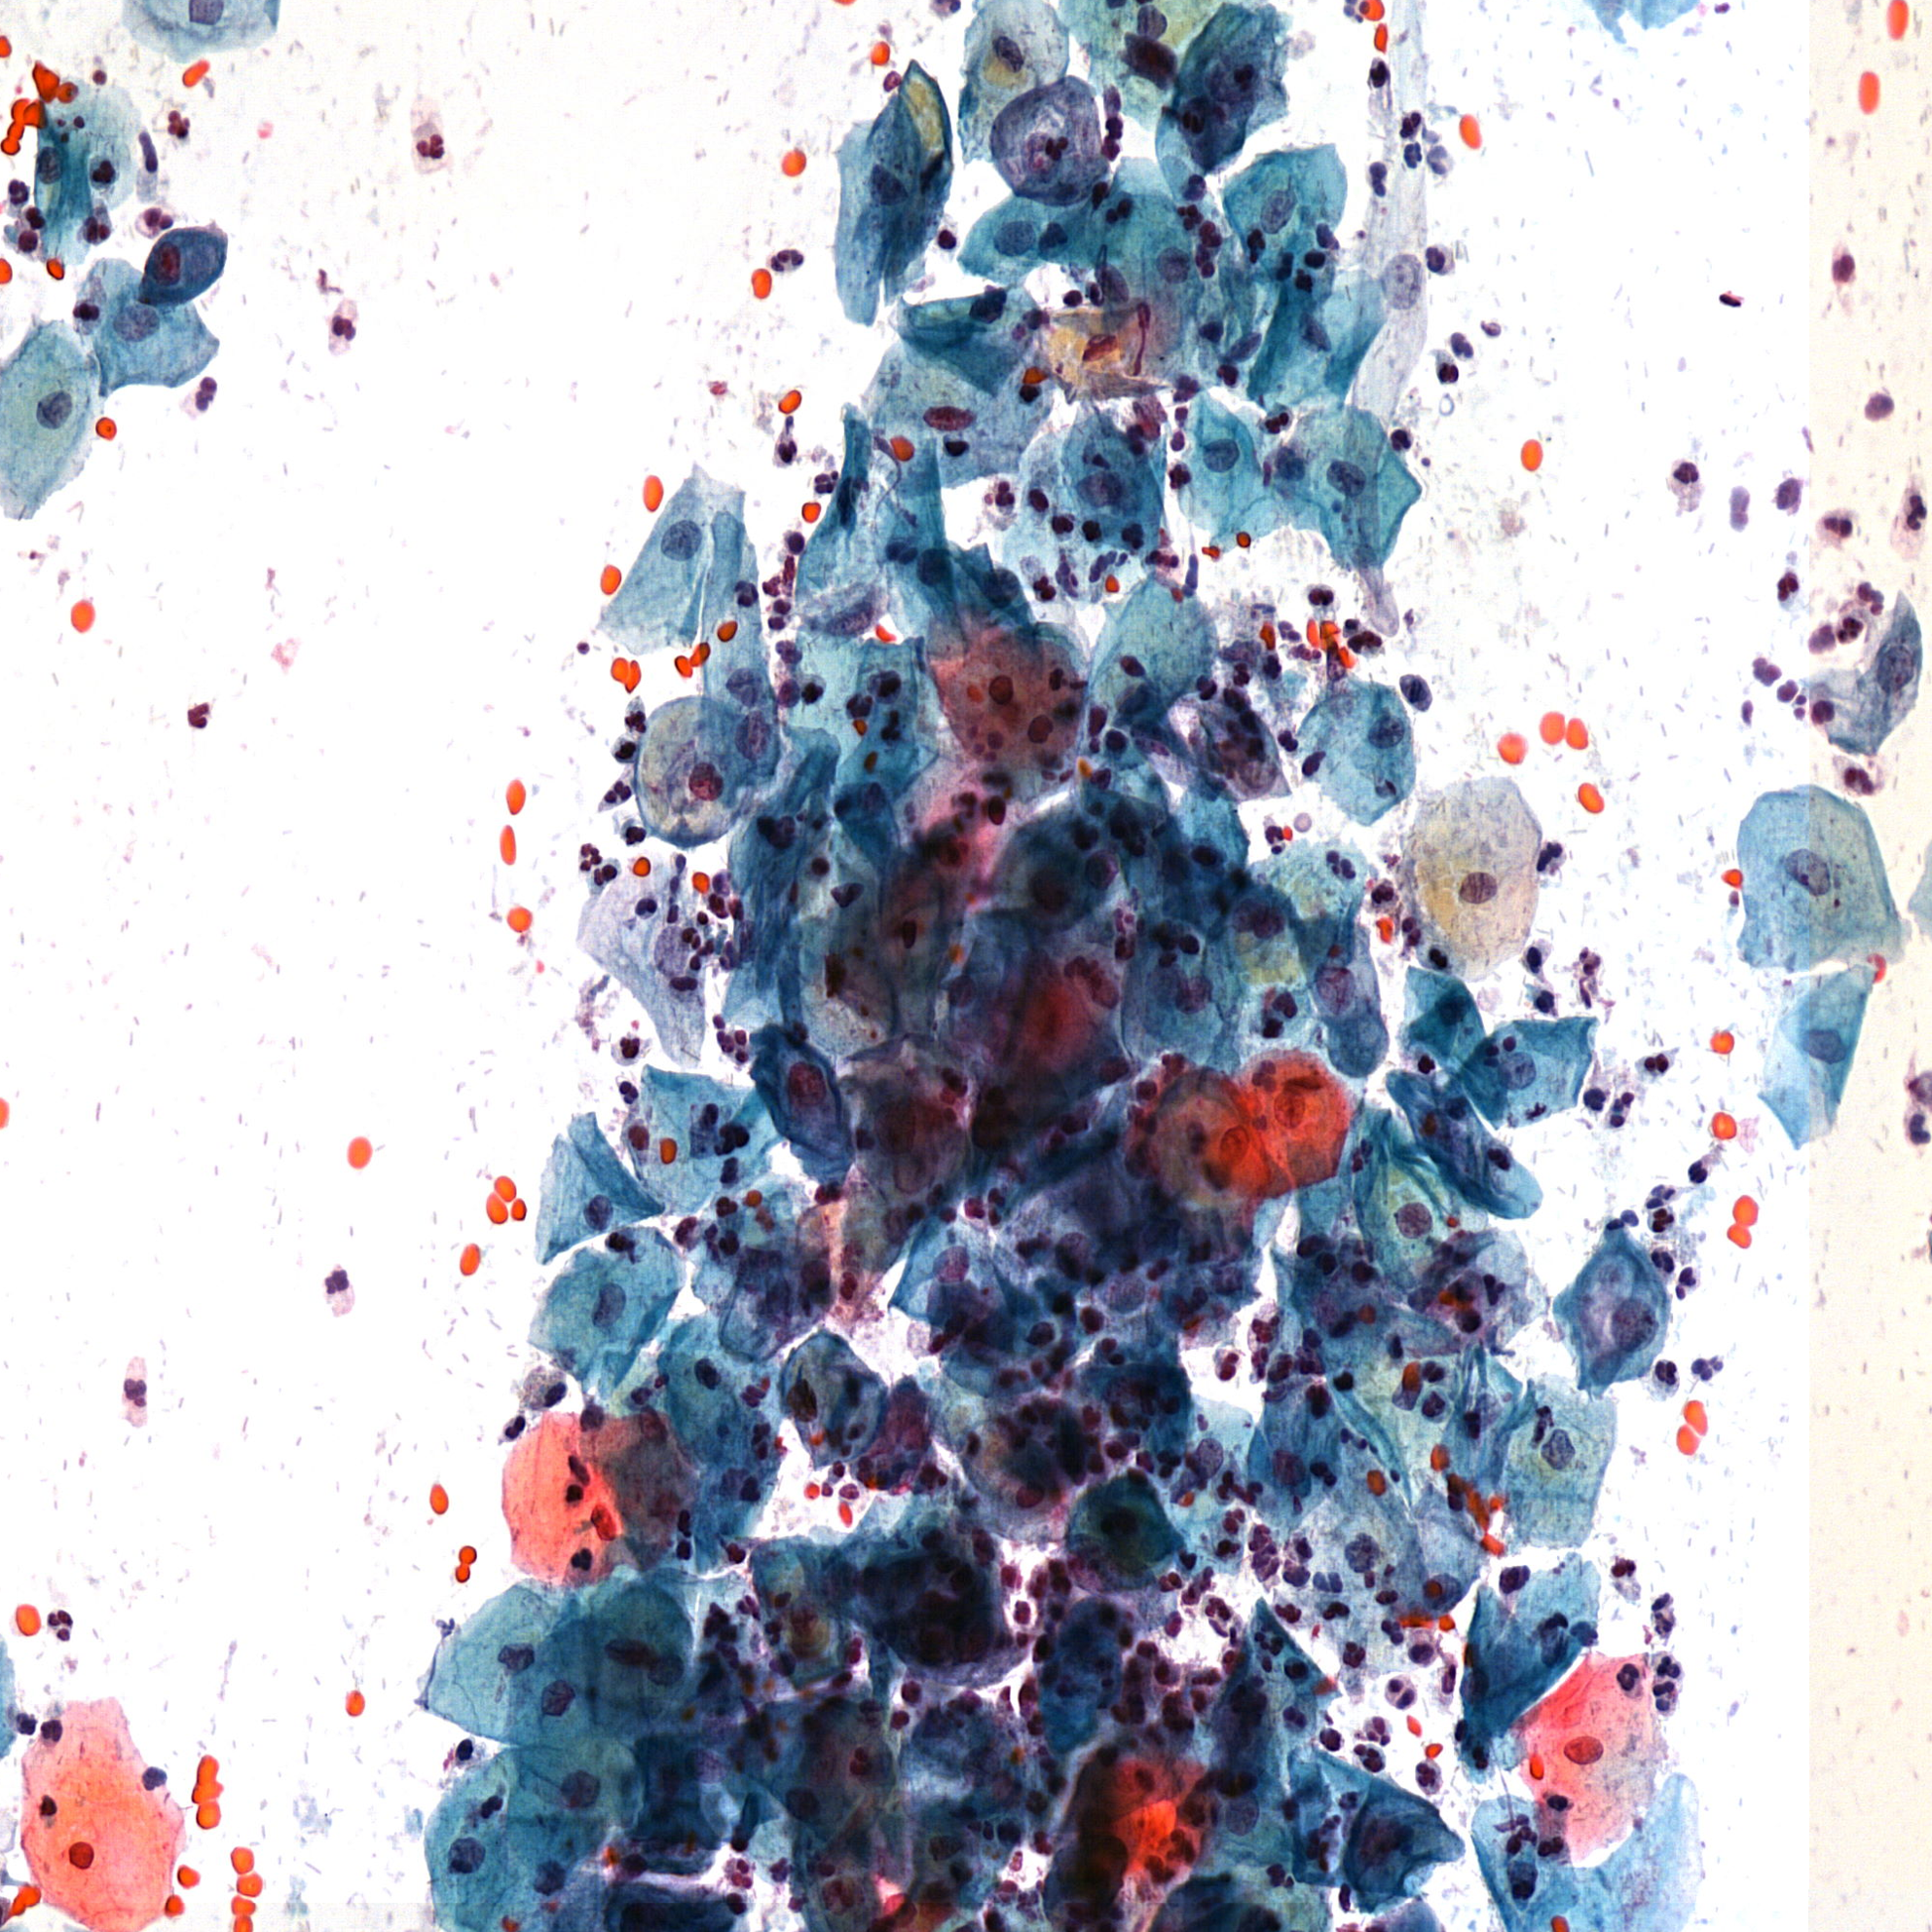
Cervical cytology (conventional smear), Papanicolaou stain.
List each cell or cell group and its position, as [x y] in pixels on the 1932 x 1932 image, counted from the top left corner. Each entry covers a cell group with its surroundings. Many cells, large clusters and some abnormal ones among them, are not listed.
Epithelial cell abnormality: [63 172]; [893 200]; [1107 488]; [1302 489]; [684 558]; [703 743]; [1328 945]; [1538 1656]; [1394 1855]
No epithelial abnormality (NILM): [1156 652]; [1361 750]; [674 1458]